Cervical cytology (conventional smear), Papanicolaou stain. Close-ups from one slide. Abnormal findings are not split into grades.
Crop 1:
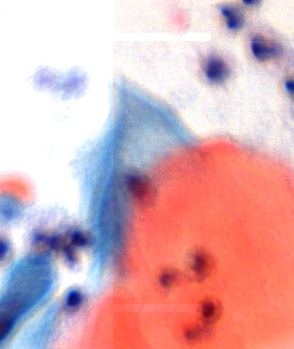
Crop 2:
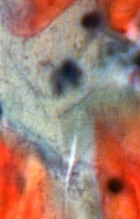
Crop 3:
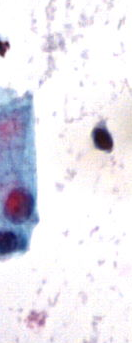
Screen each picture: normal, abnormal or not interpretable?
Crop 1: unsuitable for assessment
Crop 2: unsuitable for assessment
Crop 3: unsuitable for assessment